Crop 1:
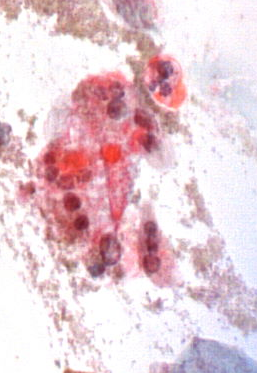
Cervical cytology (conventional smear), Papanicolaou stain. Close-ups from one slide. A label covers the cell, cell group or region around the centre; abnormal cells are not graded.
Interpretation: not suitable for evaluation.
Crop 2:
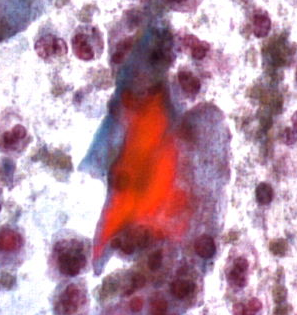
Classified as not suitable for evaluation.
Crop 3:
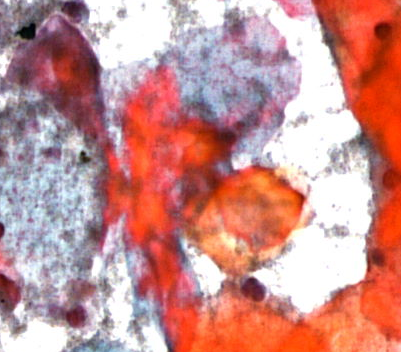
Not suitable for evaluation.
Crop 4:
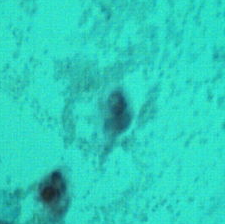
Not suitable for evaluation.
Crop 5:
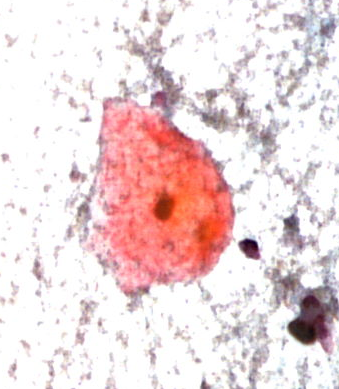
Seen here: normal cells (NILM).